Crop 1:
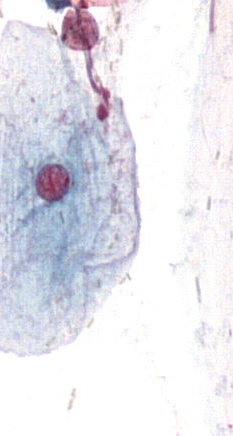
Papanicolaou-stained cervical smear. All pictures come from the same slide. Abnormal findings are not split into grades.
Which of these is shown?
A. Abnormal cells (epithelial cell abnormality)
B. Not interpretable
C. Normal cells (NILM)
C. Normal cells (NILM)
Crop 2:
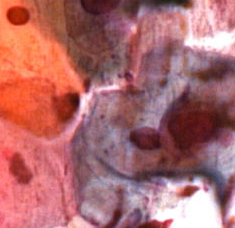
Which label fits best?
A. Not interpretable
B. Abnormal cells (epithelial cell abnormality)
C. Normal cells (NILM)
A. Not interpretable